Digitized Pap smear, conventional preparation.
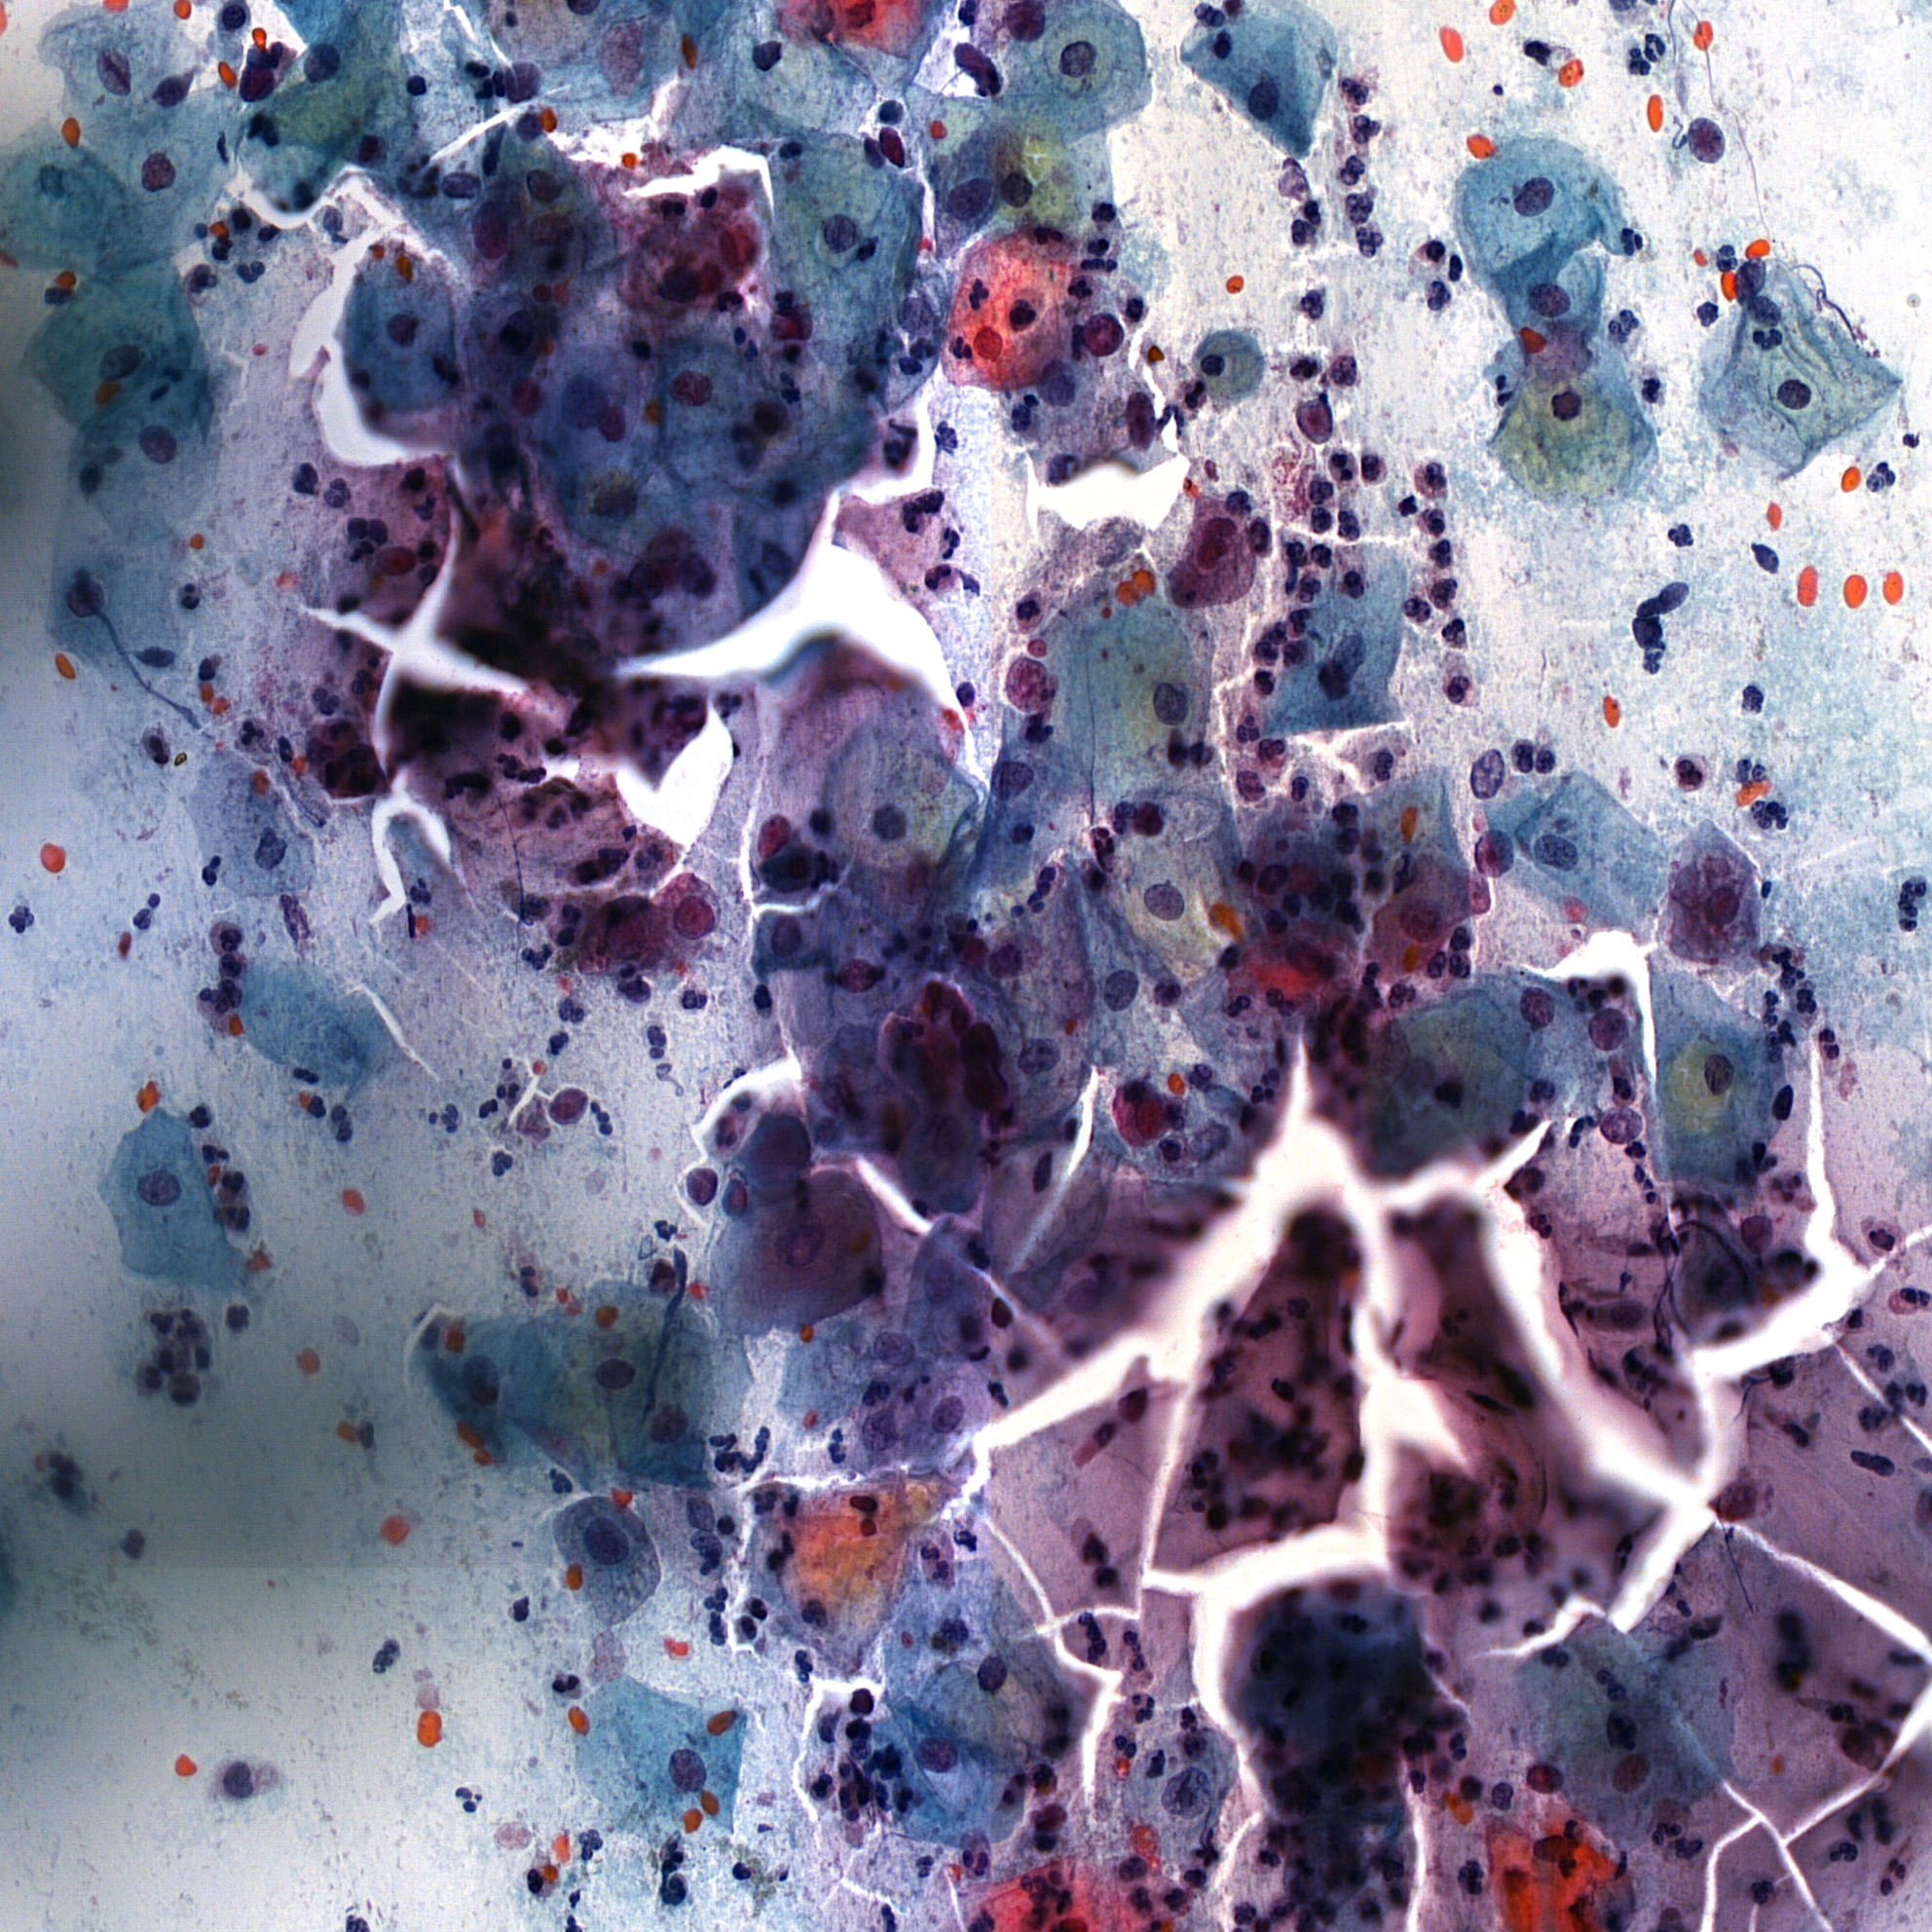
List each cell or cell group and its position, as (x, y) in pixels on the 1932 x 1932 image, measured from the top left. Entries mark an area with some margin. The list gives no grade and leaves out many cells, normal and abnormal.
Abnormal epithelial cells: (1335, 644); (260, 865); (1828, 959); (1489, 1073); (1237, 1109); (1317, 1667); (662, 1749); (1183, 1769)
Negative for intraepithelial lesion or malignancy (NILM): (1263, 81); (1237, 360); (1767, 373); (177, 1205); (1604, 1697); (1552, 1881)